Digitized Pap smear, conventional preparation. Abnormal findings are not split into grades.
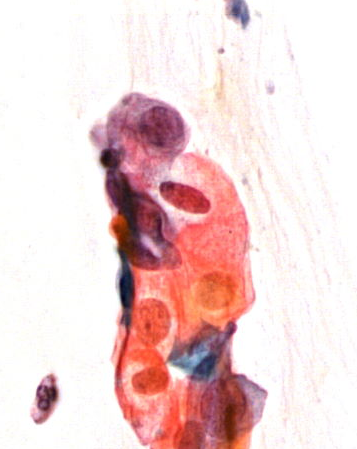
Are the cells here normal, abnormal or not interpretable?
Seen here: abnormal epithelial cells.